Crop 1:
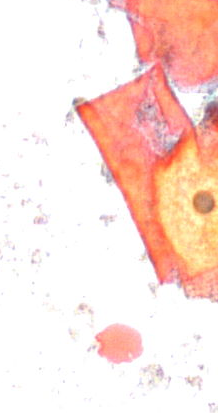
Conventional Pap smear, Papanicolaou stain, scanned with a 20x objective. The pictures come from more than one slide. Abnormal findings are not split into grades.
{"screening_result": "not interpretable"}
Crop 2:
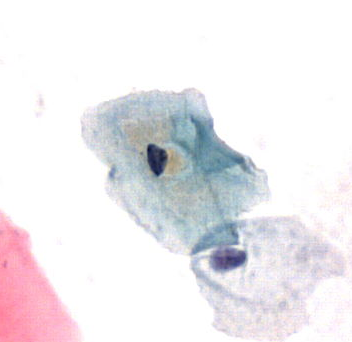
{"screening_result": "normal cells (NILM)"}
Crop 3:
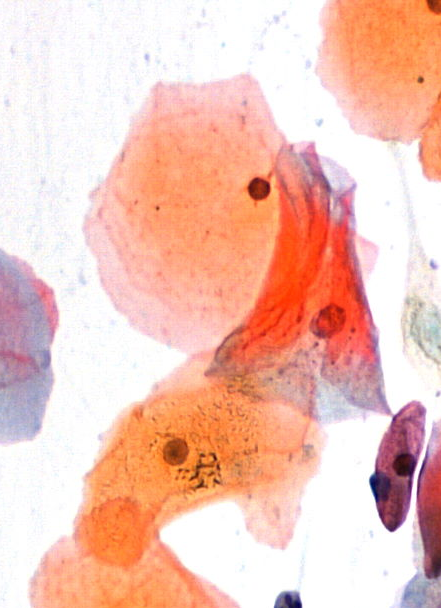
{"screening_result": "normal cells (NILM)"}
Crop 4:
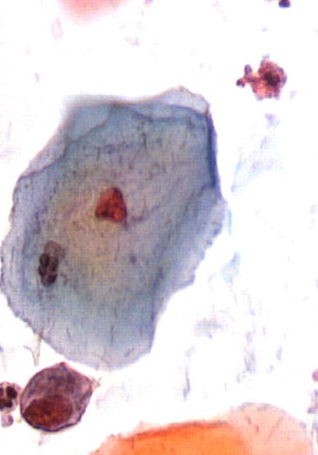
{"screening_result": "normal cells (NILM)"}
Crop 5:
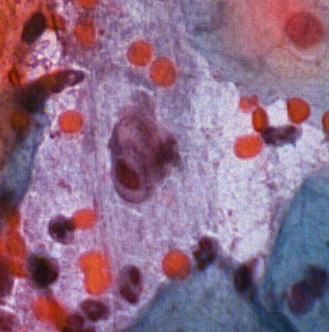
{"screening_result": "normal cells (NILM)"}